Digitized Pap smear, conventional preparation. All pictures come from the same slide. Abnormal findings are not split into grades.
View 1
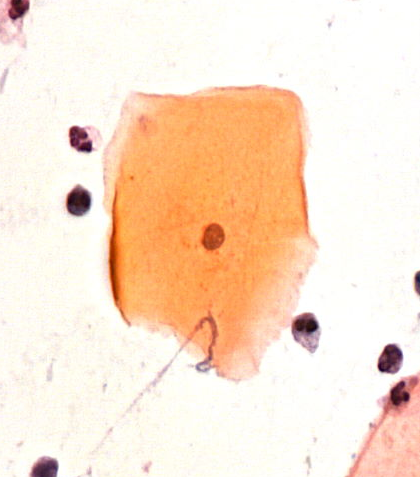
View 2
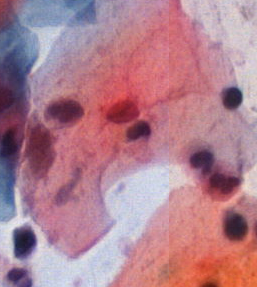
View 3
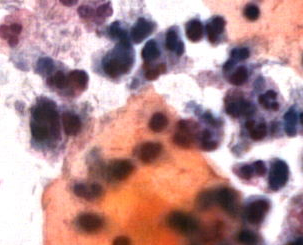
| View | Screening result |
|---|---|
| 1 | no epithelial abnormality (NILM) |
| 2 | no epithelial abnormality (NILM) |
| 3 | no epithelial abnormality (NILM) |